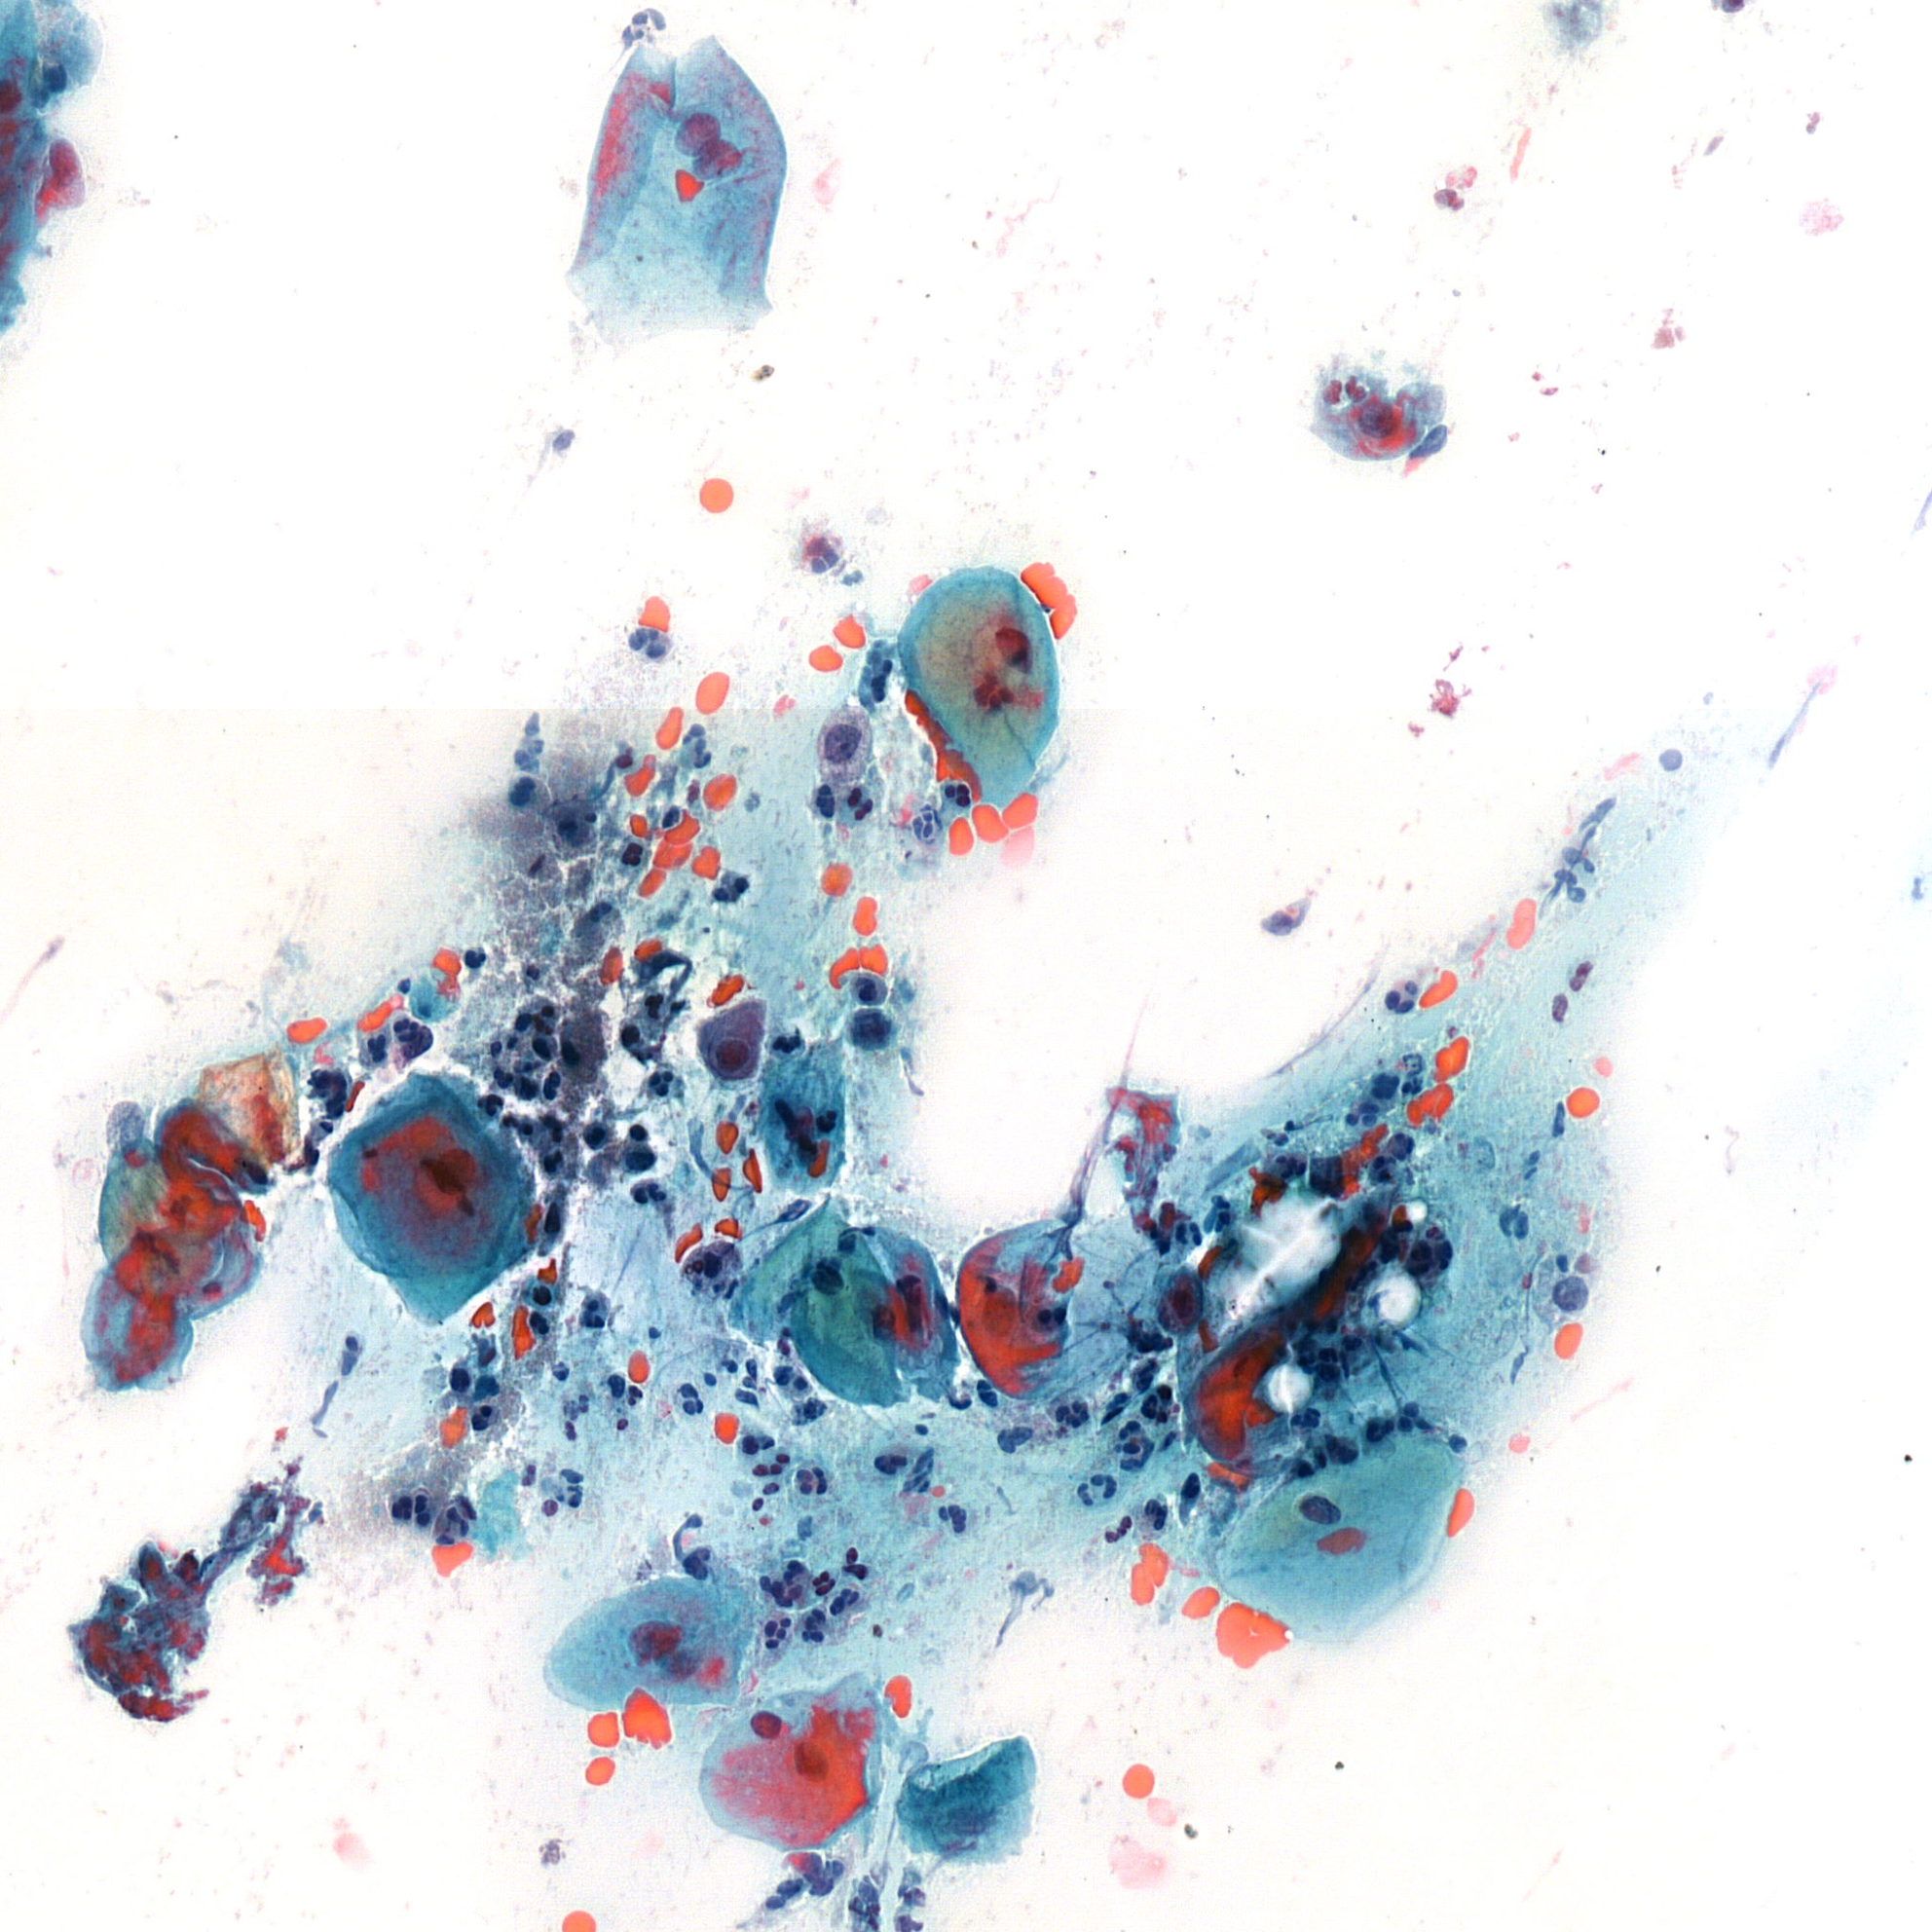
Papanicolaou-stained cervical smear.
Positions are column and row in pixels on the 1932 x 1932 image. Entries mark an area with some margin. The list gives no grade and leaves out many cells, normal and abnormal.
Negative for intraepithelial lesion or malignancy (NILM): column 681, row 207; column 964, row 646; column 647, row 1023; column 649, row 1634; column 788, row 1771